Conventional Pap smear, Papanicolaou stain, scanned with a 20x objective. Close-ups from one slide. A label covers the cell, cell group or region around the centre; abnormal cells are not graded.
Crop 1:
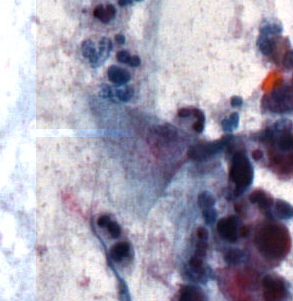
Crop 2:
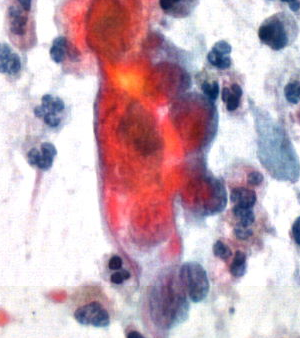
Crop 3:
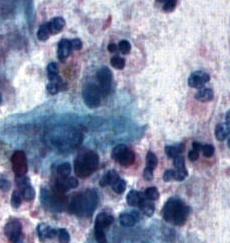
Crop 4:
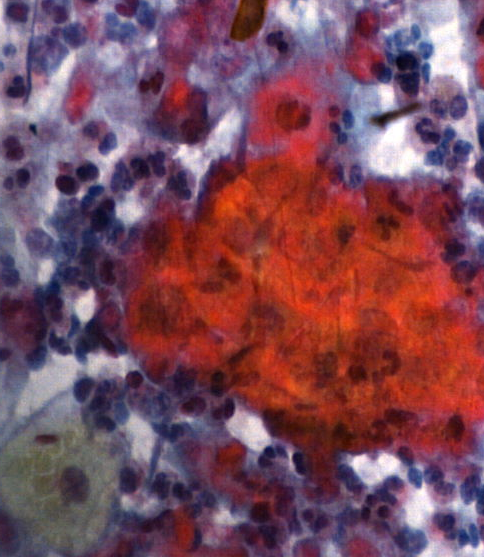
Crop 1: not suitable for evaluation
Crop 2: abnormal epithelial cells
Crop 3: not suitable for evaluation
Crop 4: not suitable for evaluation